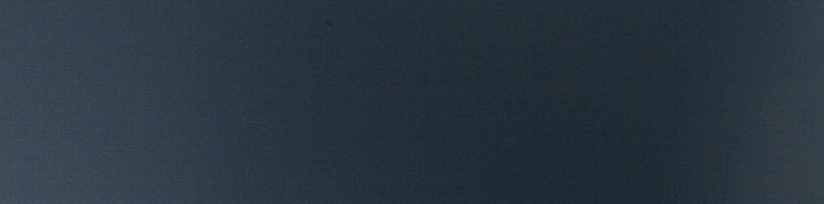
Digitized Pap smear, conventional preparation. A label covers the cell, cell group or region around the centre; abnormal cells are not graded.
Screening result: not interpretable